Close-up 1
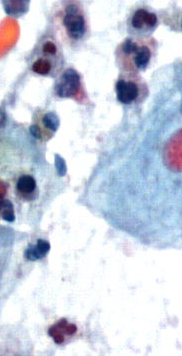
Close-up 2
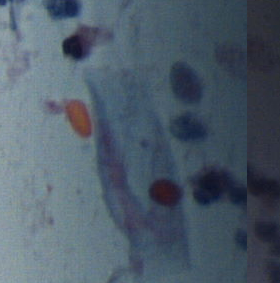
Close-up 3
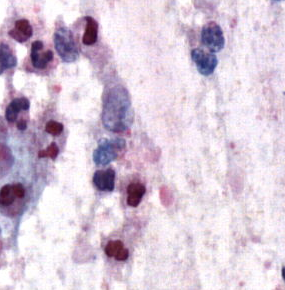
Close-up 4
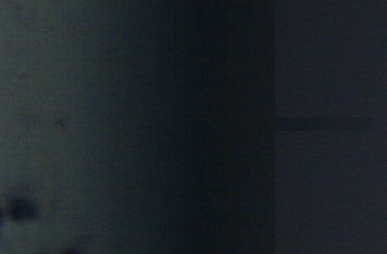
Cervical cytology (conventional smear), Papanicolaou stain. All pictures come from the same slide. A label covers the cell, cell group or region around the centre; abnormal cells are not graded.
Close-up 1: unsuitable for assessment
Close-up 2: unsuitable for assessment
Close-up 3: unsuitable for assessment
Close-up 4: unsuitable for assessment